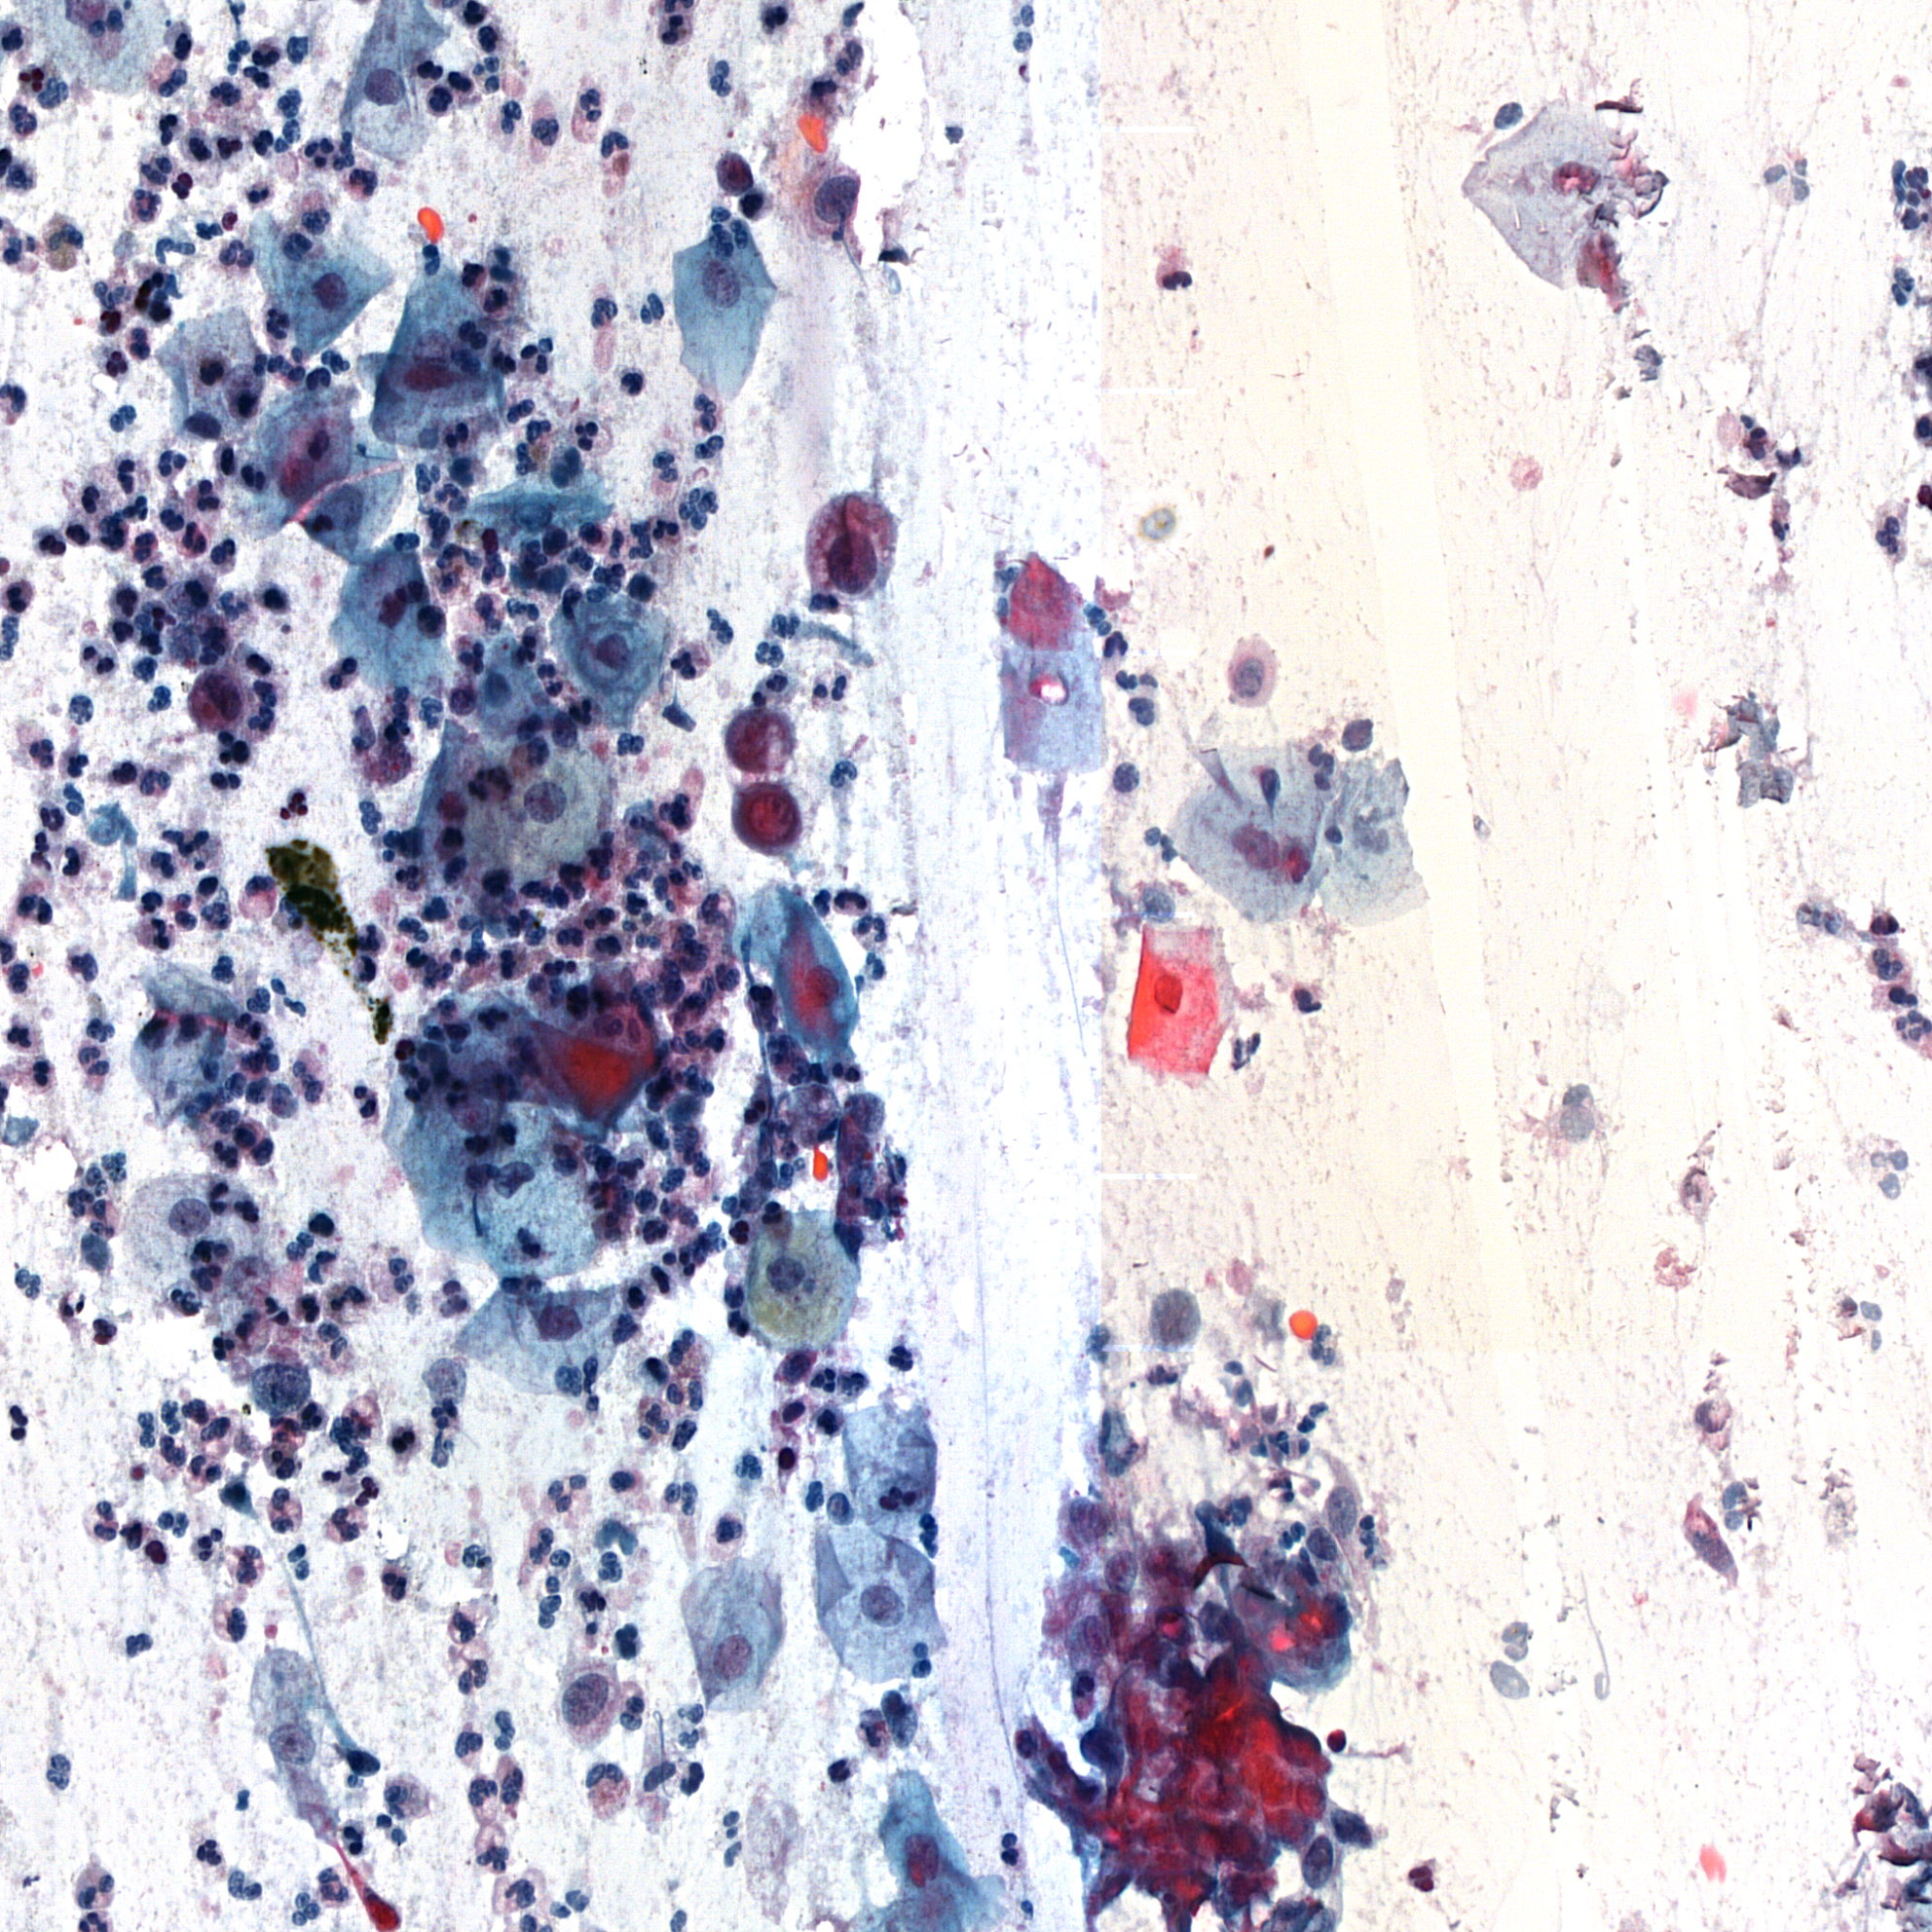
Conventional Pap smear, Papanicolaou stain, scanned with a 20x objective.
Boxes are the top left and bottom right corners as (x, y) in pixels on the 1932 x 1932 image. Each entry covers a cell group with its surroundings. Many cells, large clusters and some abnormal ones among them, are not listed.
1. Not interpretable: (471, 383), (693, 618)
2. Not interpretable: (693, 810), (895, 1023)
3. Not interpretable: (50, 953), (322, 1215)
4. Not interpretable: (172, 1556), (424, 1856)
5. Epithelial cell abnormality: (790, 1694), (1064, 1932)